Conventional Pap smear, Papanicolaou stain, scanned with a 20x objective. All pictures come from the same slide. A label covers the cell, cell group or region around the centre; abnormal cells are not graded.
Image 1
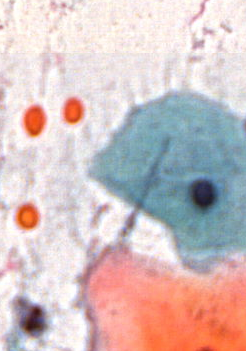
Seen here: normal, NILM.
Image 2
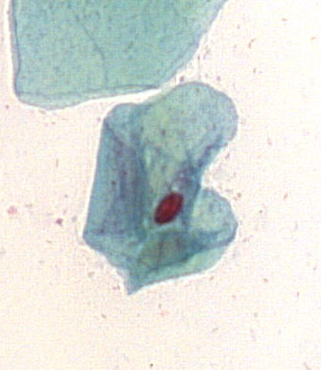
Classified as normal, NILM.
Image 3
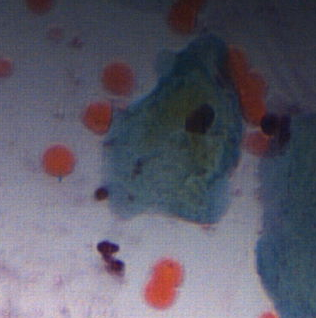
Normal, NILM.
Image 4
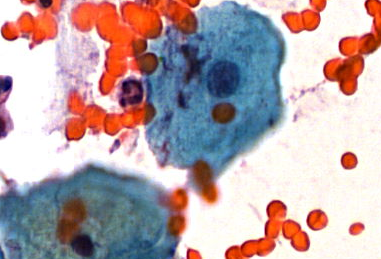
Normal, NILM.